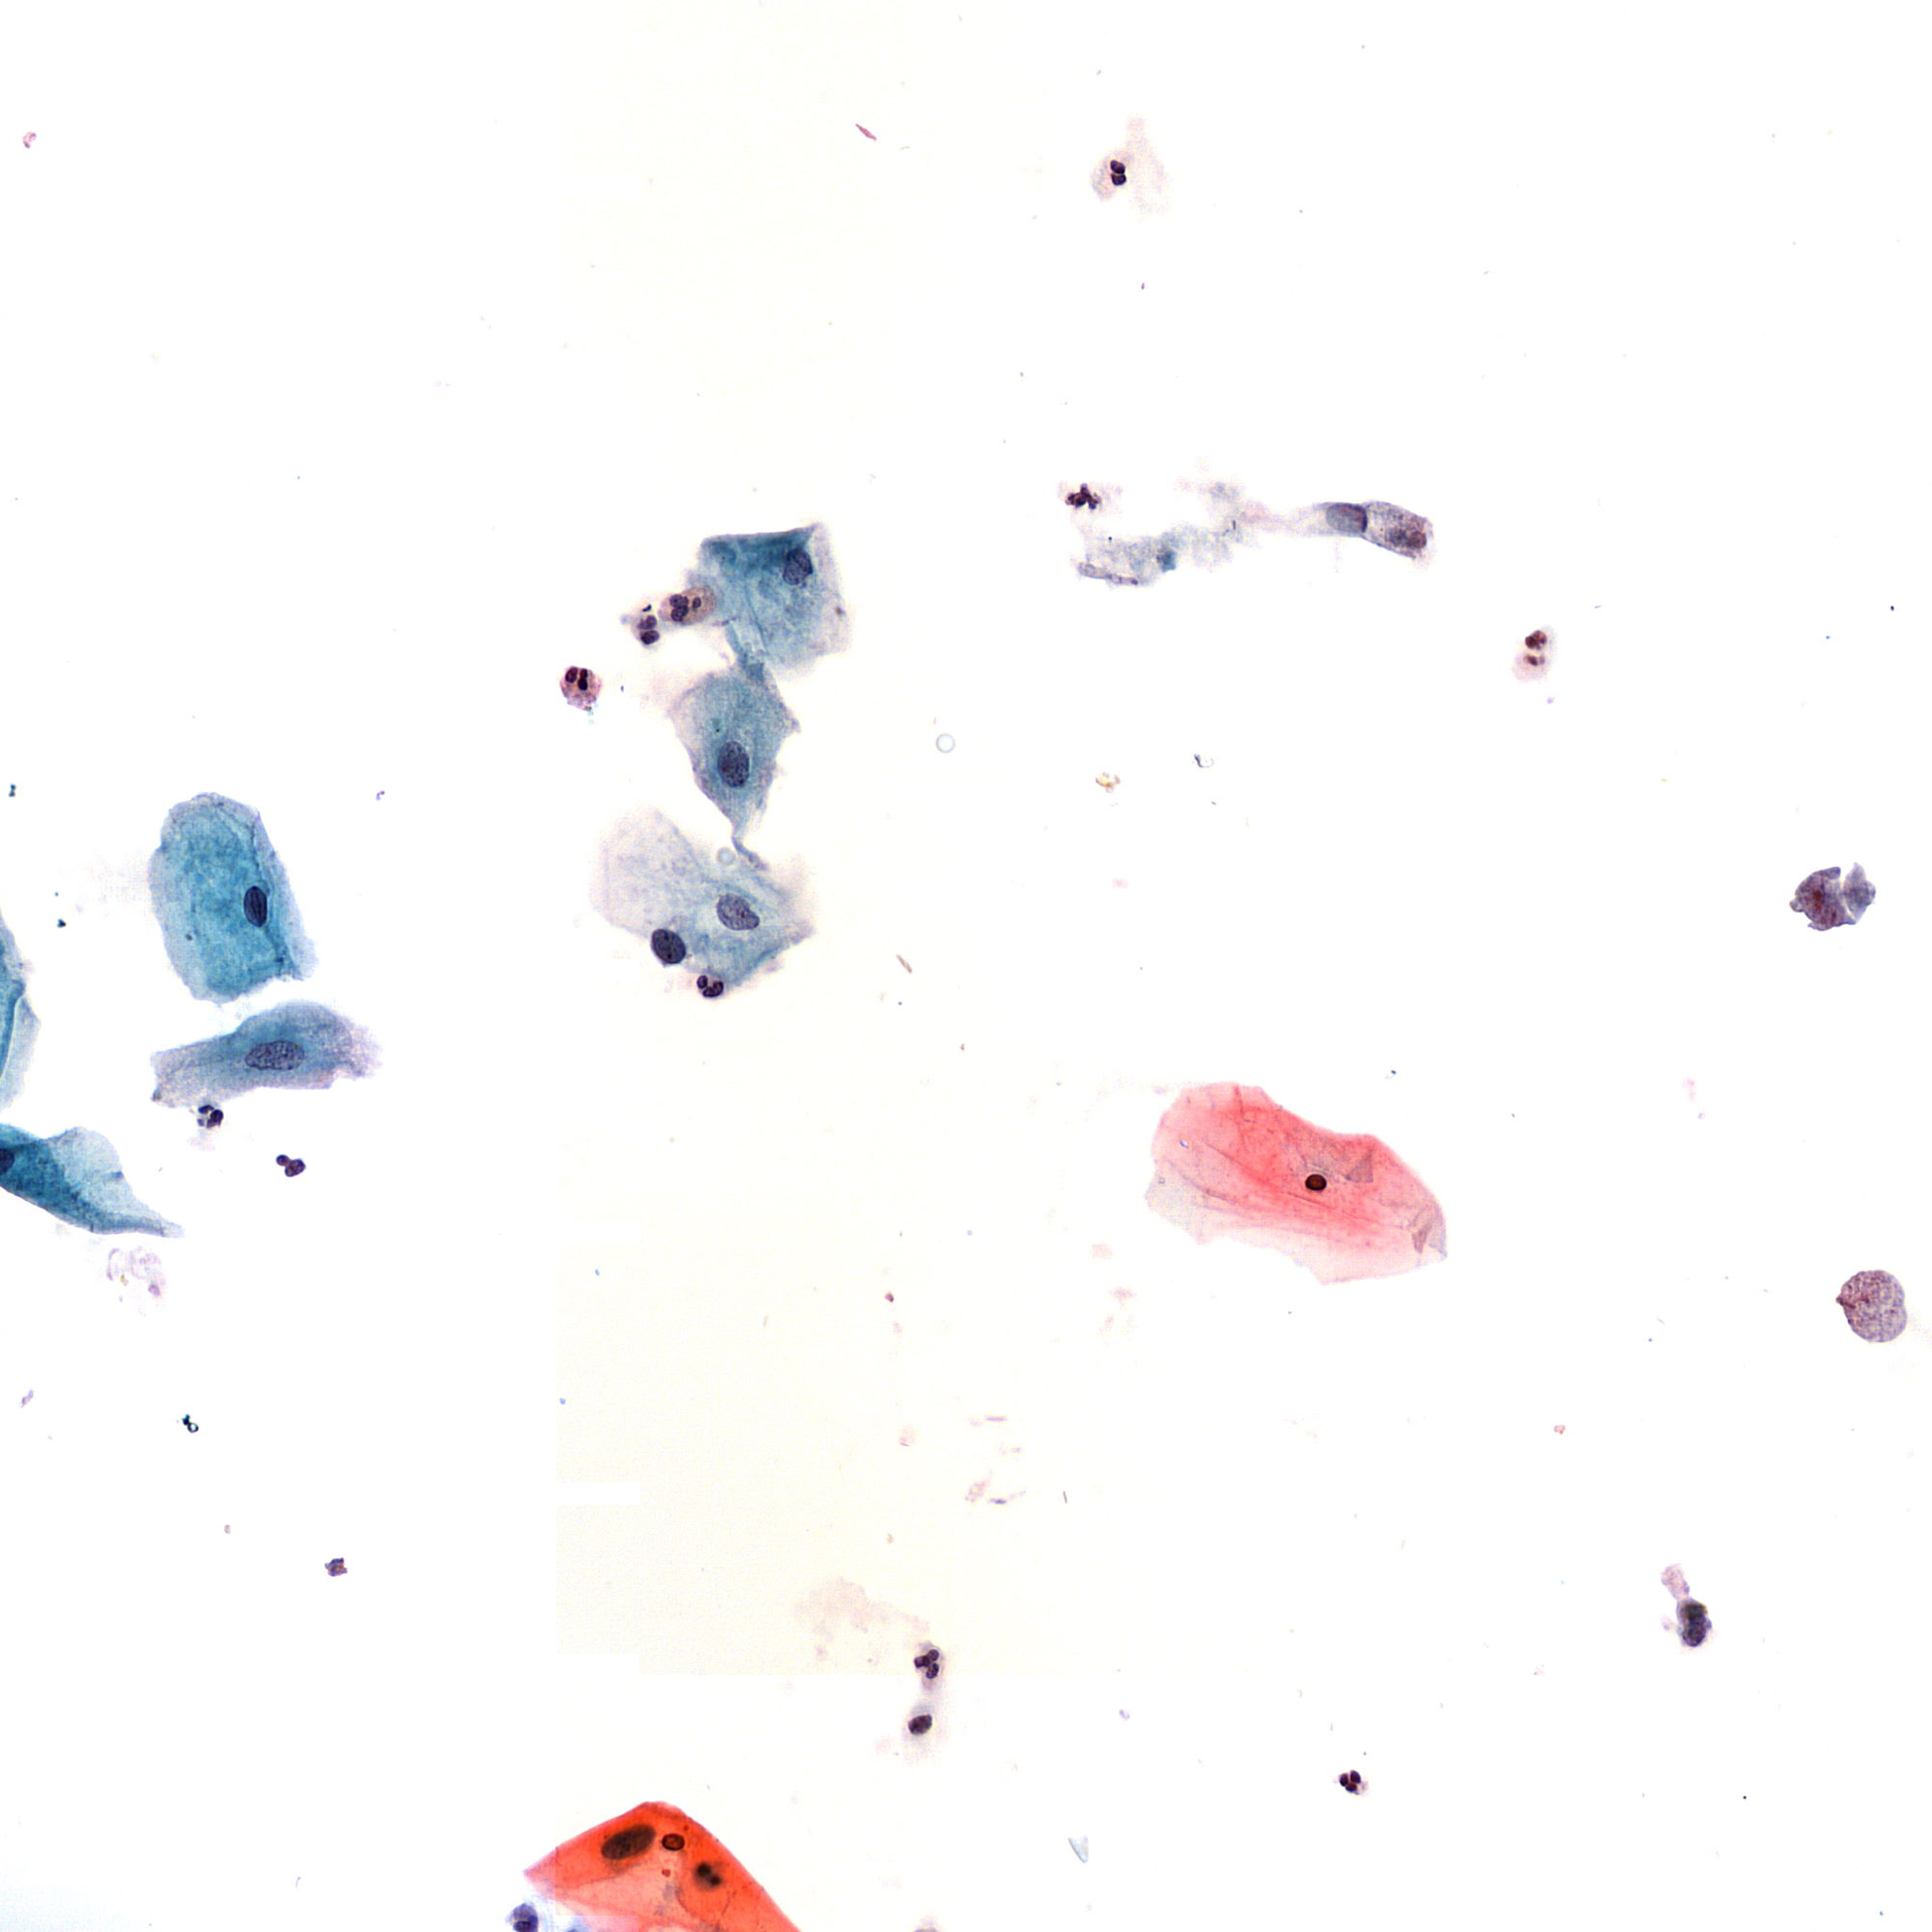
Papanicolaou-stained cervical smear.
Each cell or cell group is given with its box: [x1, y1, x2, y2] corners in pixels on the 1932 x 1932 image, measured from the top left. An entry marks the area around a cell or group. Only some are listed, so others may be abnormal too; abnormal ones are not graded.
- [104, 925, 455, 1186]: abnormal epithelial cells